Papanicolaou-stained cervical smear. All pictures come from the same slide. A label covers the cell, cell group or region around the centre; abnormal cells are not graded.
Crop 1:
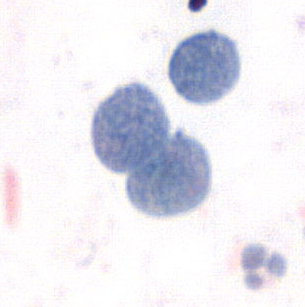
Read as not interpretable.
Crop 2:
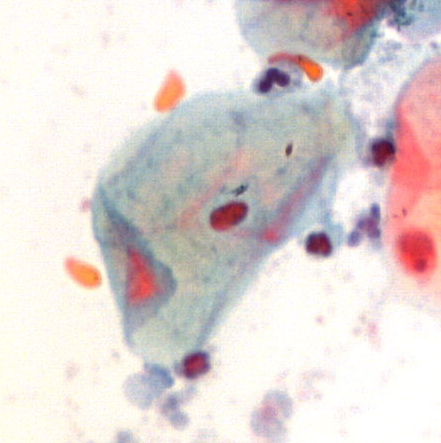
Classified as negative for intraepithelial lesion or malignancy (NILM).
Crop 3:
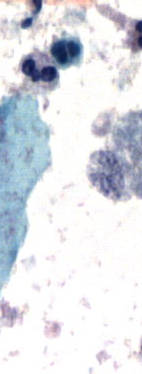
Classified as not interpretable.
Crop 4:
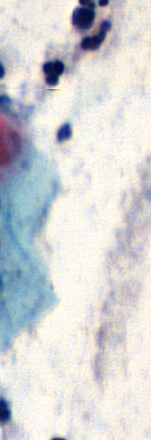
Not interpretable.
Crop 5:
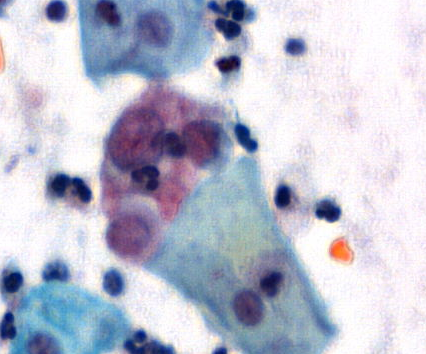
Interpretation: not interpretable.